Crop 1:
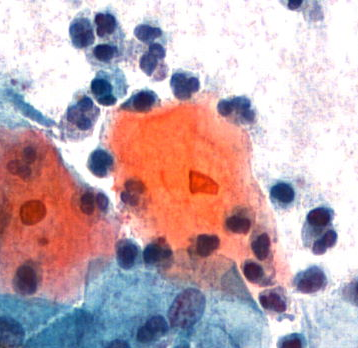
Conventional Pap smear, Papanicolaou stain, scanned with a 20x objective.
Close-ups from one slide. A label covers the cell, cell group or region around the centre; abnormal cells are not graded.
Normal, NILM.
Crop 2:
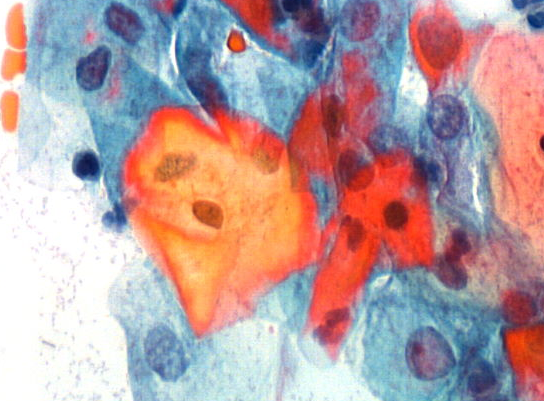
Read as epithelial cell abnormality.
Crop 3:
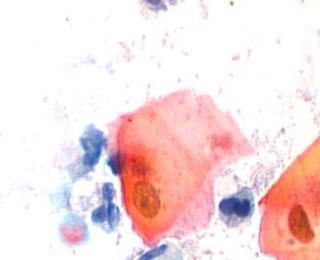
Normal, NILM.